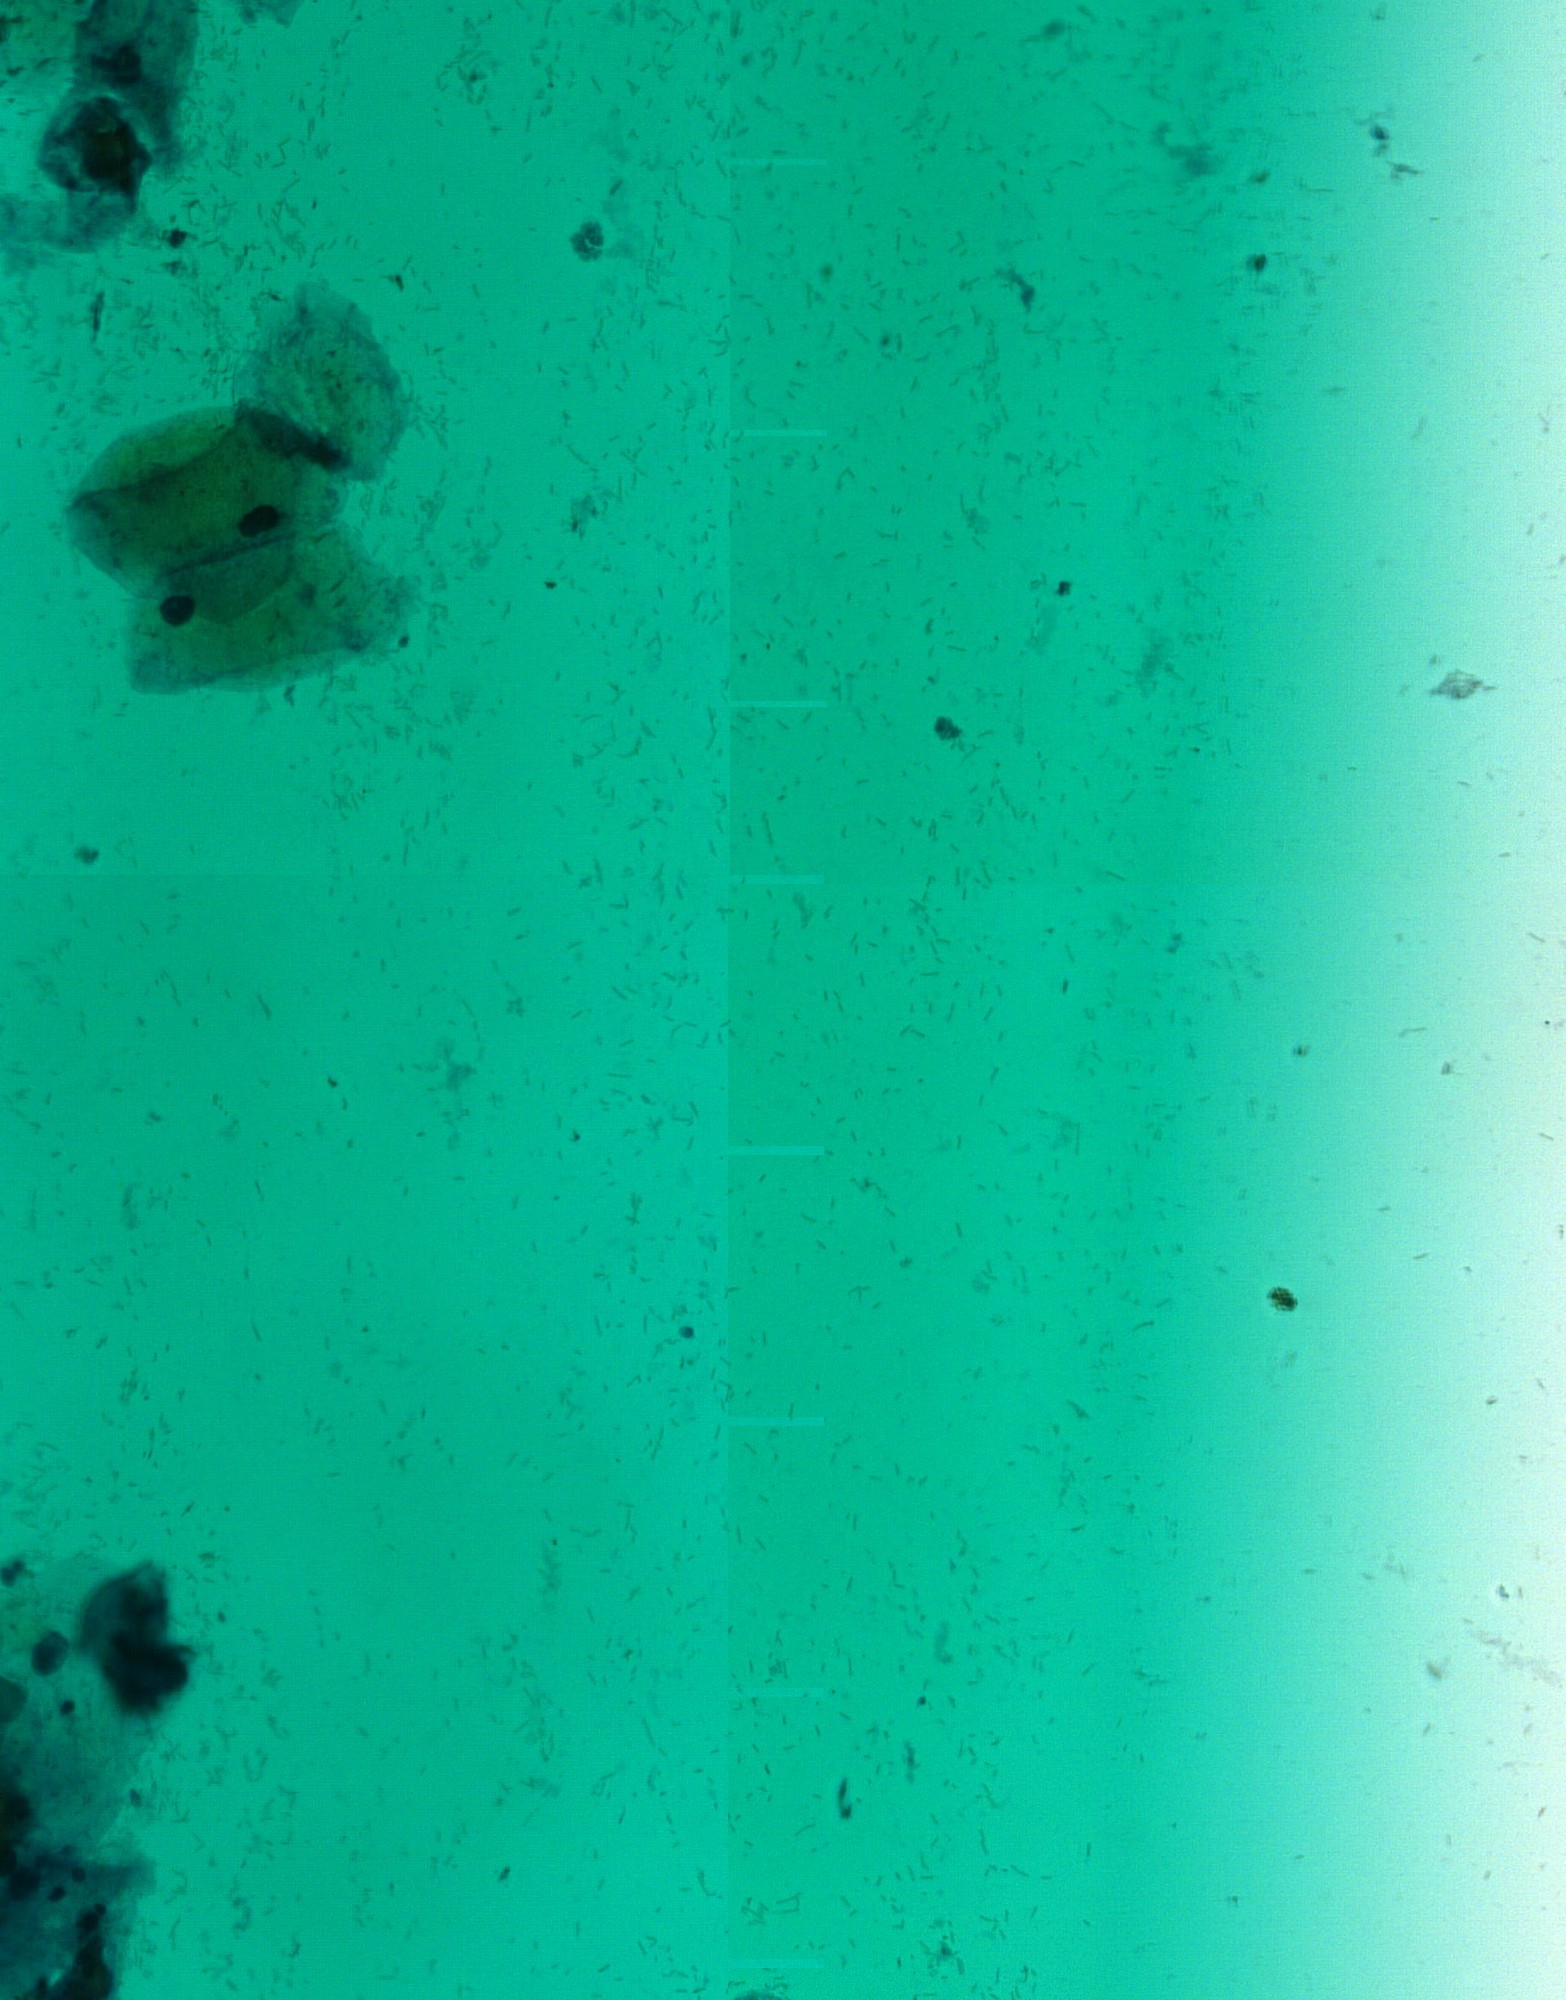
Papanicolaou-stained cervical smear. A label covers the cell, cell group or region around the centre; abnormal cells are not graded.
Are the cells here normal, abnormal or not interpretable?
Interpretation: unsuitable for assessment.